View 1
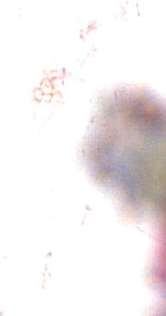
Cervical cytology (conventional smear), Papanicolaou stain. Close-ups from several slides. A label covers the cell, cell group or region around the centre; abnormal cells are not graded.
Classified as not interpretable.
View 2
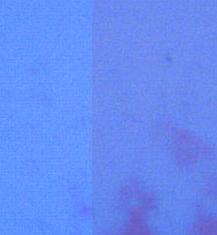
Not interpretable.
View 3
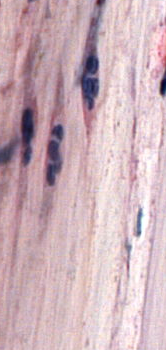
Not interpretable.
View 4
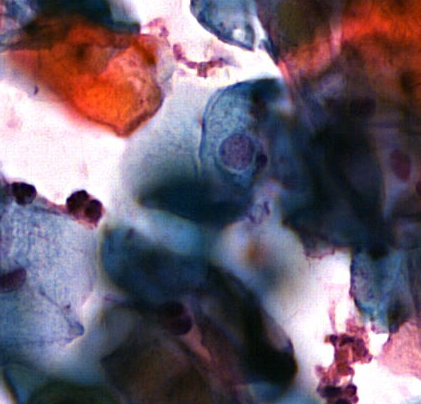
Read as normal cells (NILM).
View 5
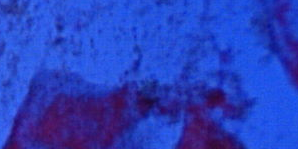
Not interpretable.
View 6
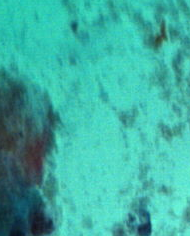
Interpretation: not interpretable.
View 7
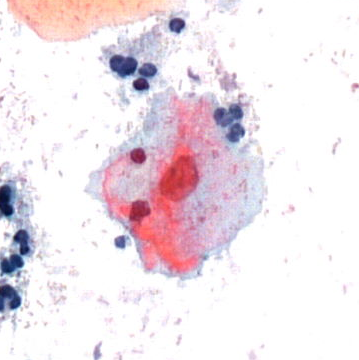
Classified as epithelial cell abnormality.
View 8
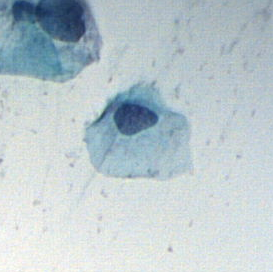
Read as epithelial cell abnormality.